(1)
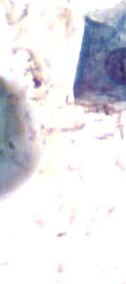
Cervical cytology (conventional smear), Papanicolaou stain.
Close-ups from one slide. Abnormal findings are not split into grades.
Read as not suitable for evaluation.
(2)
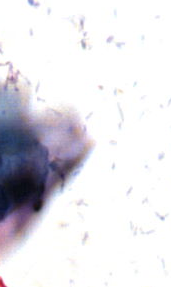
Classified as not suitable for evaluation.
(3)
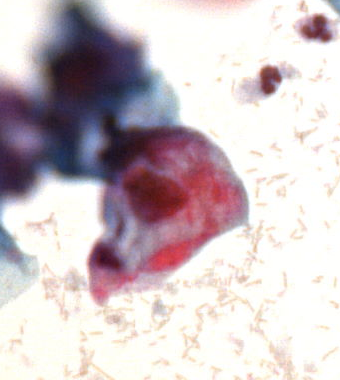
Not suitable for evaluation.
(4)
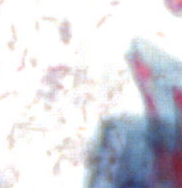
Classified as not suitable for evaluation.